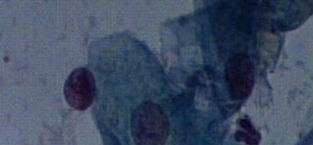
Papanicolaou-stained cervical smear.
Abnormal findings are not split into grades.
Seen here: abnormal cells (epithelial cell abnormality).